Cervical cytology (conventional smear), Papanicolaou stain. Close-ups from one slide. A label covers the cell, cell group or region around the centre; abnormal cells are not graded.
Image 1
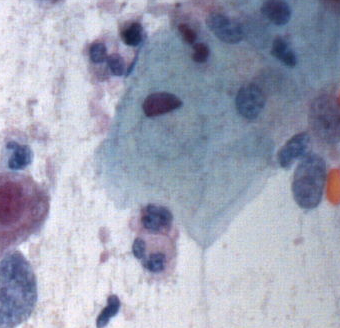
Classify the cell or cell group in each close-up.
Interpretation: not suitable for evaluation.
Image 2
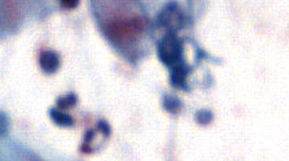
Read as not suitable for evaluation.
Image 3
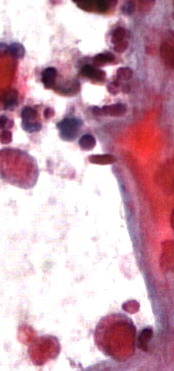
Interpretation: not suitable for evaluation.
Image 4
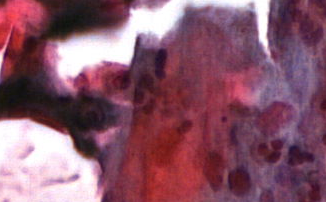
Classified as not suitable for evaluation.
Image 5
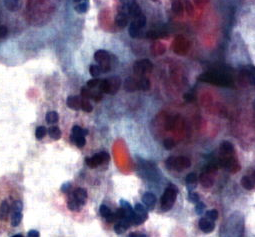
Read as abnormal epithelial cells.